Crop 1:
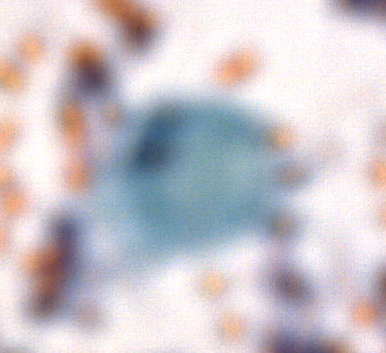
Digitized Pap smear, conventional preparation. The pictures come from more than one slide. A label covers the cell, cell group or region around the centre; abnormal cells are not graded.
Screening result: unsuitable for assessment
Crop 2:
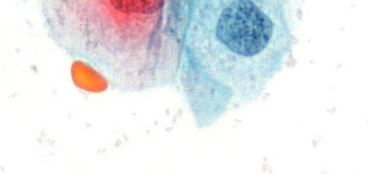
Screening result: abnormal epithelial cells
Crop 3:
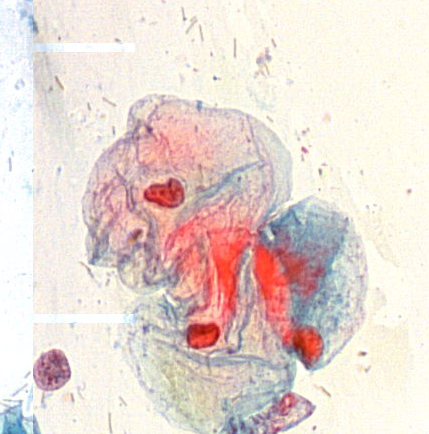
Screening result: normal cells (NILM)
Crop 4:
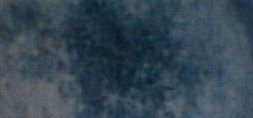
Screening result: unsuitable for assessment
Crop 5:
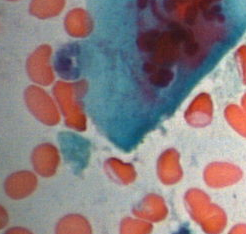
Screening result: normal cells (NILM)